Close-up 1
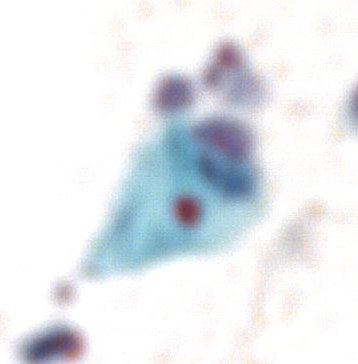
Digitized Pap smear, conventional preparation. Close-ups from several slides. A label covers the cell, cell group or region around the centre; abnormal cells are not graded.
Screening result: unsuitable for assessment
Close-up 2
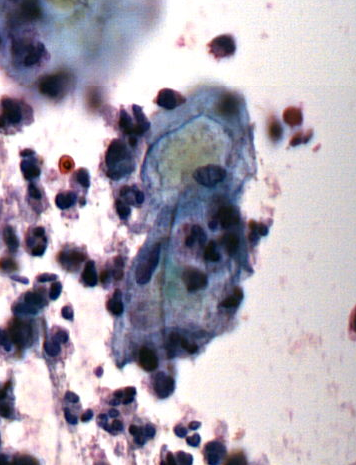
Screening result: normal cells (NILM)
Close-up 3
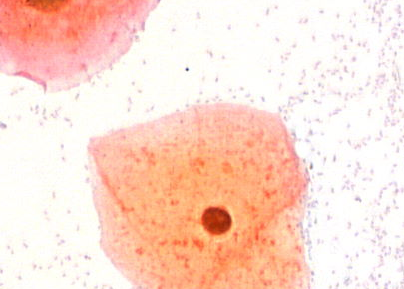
Screening result: normal cells (NILM)
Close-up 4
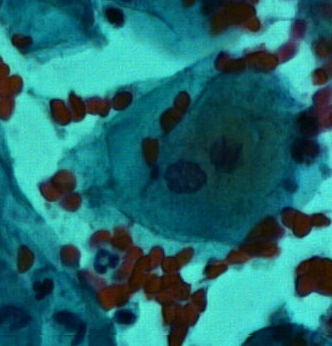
Screening result: normal cells (NILM)